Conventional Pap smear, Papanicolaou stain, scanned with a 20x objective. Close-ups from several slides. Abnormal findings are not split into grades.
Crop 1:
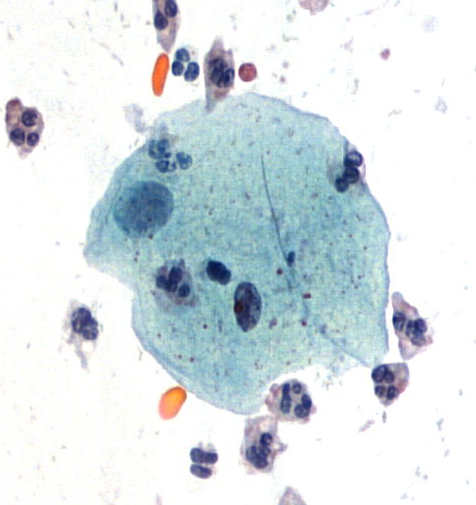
Classified as normal, NILM.
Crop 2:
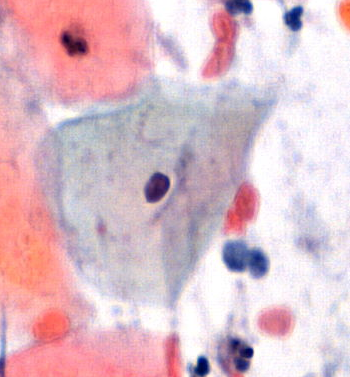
Normal, NILM.
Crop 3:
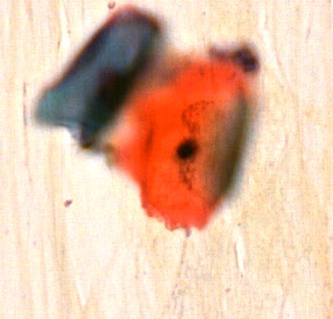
Normal, NILM.
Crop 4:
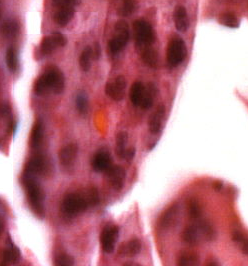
Seen here: unsuitable for assessment.
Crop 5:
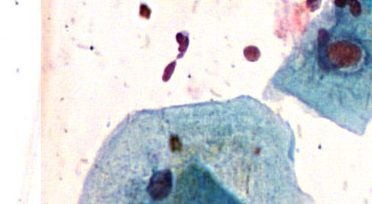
Classified as normal, NILM.
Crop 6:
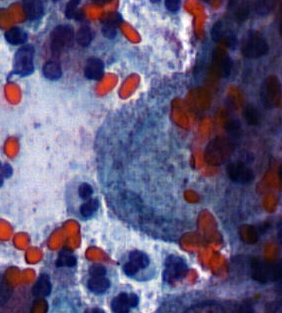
Interpretation: normal, NILM.
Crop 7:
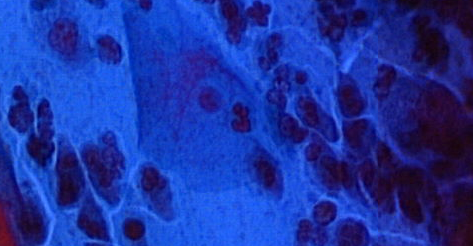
Seen here: unsuitable for assessment.
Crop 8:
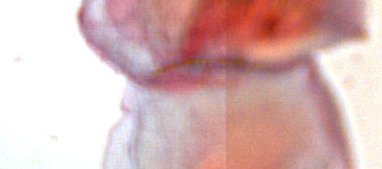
Unsuitable for assessment.